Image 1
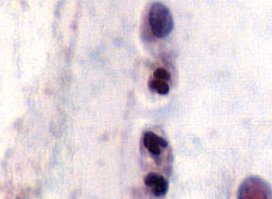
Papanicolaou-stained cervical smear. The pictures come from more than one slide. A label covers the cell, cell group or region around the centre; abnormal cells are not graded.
Screening result: normal, NILM
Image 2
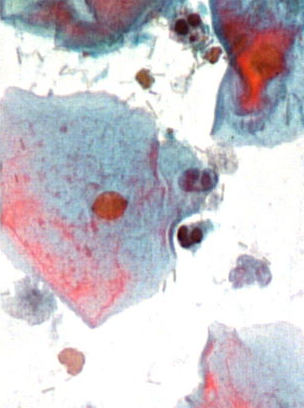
Screening result: normal, NILM
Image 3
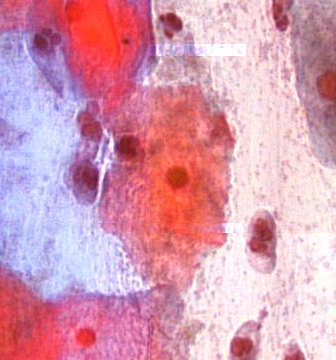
Screening result: normal, NILM
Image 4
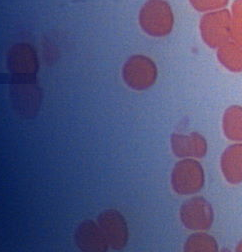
Screening result: unsuitable for assessment